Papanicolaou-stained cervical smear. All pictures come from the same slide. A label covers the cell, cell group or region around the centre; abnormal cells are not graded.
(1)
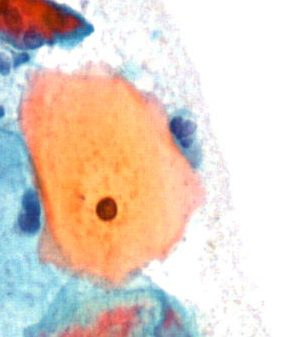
Read as no epithelial abnormality (NILM).
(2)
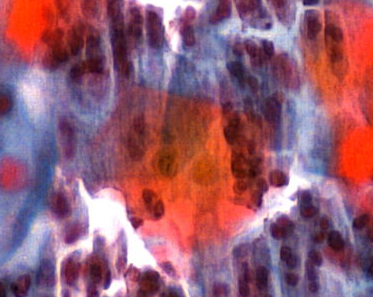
Classified as no epithelial abnormality (NILM).
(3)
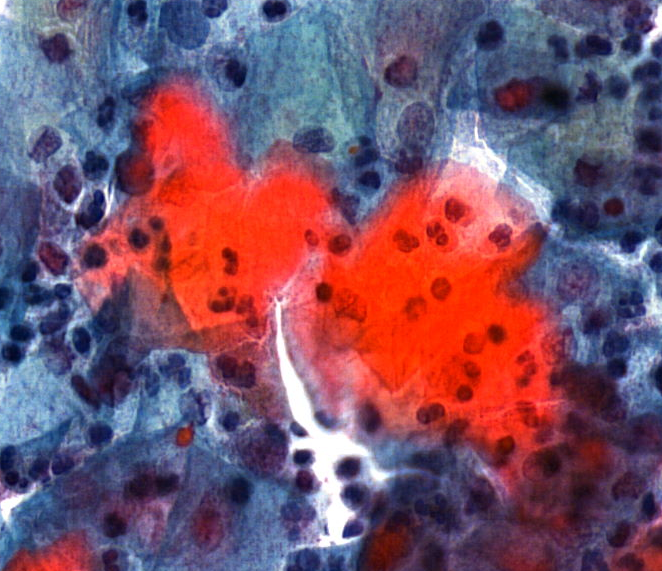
Read as no epithelial abnormality (NILM).
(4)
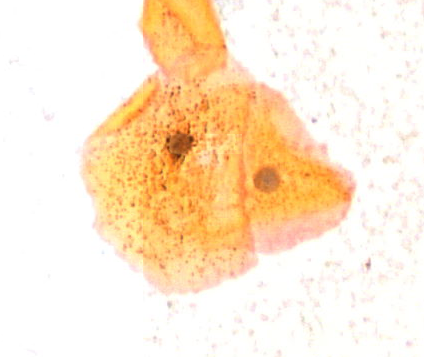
Classified as no epithelial abnormality (NILM).
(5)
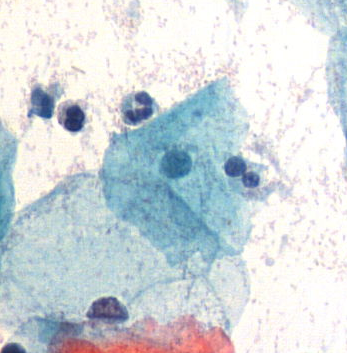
Classified as no epithelial abnormality (NILM).